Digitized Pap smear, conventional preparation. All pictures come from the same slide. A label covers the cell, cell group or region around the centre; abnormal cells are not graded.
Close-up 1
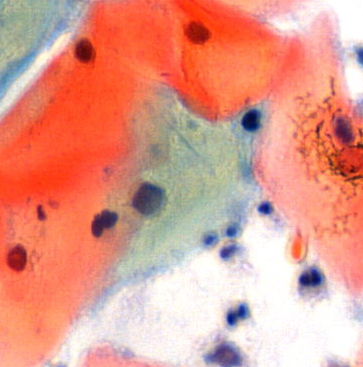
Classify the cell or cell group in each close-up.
Not interpretable.
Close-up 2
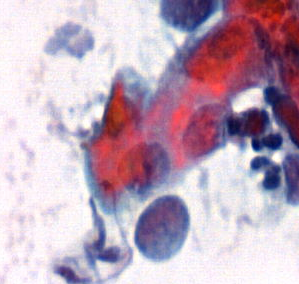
Classified as abnormal epithelial cells.
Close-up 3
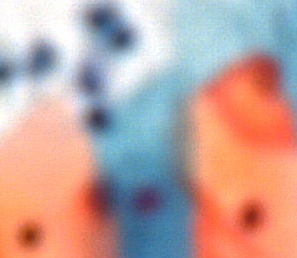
Not interpretable.
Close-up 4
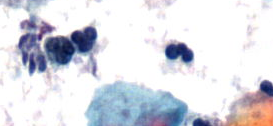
Read as not interpretable.
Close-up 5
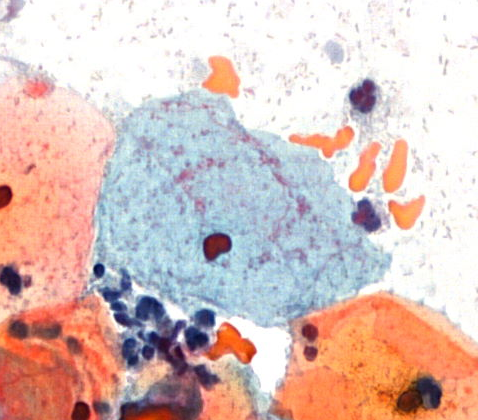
Seen here: negative for intraepithelial lesion or malignancy (NILM).